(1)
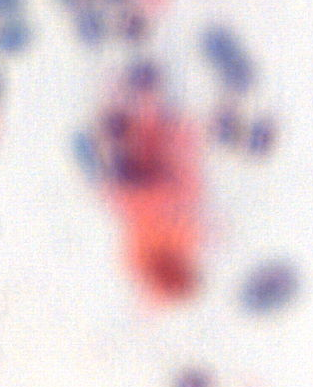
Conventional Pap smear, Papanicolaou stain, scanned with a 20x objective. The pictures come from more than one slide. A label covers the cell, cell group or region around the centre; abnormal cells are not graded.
Screening result: unsuitable for assessment
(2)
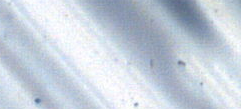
Screening result: unsuitable for assessment
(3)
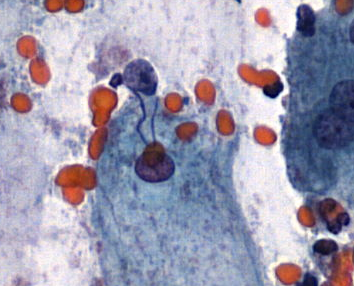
Screening result: normal, NILM
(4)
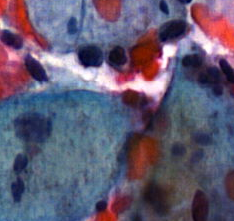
Screening result: normal, NILM
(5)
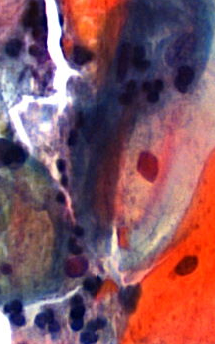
Screening result: normal, NILM
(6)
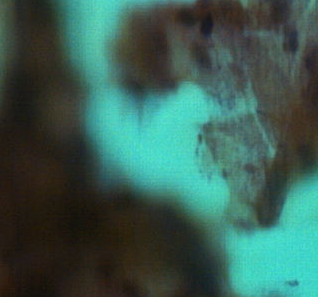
Screening result: unsuitable for assessment